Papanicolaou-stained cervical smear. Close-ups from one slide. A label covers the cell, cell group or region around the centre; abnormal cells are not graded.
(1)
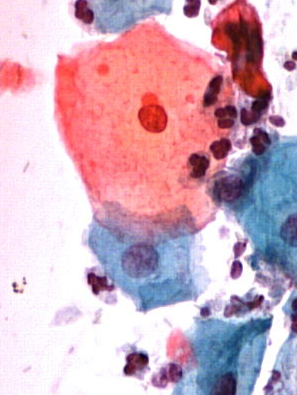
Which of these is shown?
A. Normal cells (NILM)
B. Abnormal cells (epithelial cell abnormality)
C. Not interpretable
A. Normal cells (NILM)
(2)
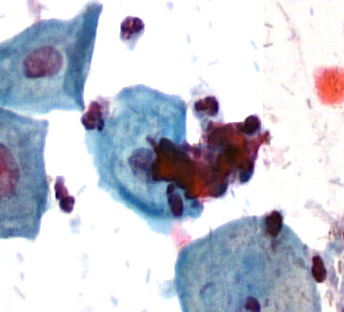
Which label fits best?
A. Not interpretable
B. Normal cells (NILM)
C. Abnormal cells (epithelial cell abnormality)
B. Normal cells (NILM)
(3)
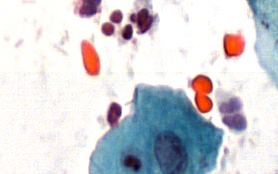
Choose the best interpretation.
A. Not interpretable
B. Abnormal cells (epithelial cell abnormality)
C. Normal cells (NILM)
B. Abnormal cells (epithelial cell abnormality)